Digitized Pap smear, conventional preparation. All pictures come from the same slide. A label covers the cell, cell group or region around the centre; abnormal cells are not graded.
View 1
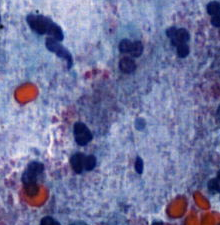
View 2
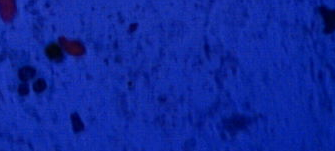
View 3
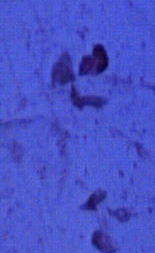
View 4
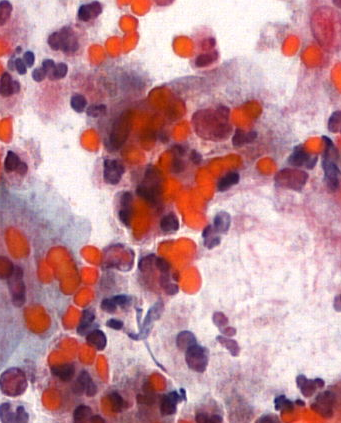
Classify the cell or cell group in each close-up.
View 1: unsuitable for assessment
View 2: unsuitable for assessment
View 3: unsuitable for assessment
View 4: unsuitable for assessment